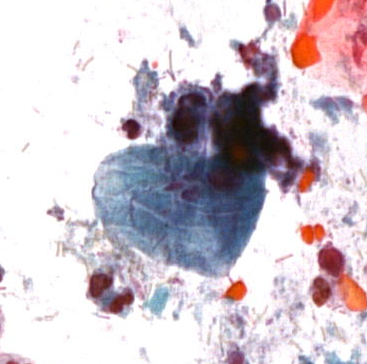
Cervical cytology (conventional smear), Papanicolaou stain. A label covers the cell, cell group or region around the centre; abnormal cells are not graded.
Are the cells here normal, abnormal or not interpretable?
Interpretation: unsuitable for assessment.